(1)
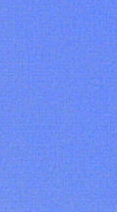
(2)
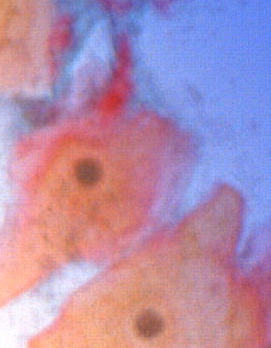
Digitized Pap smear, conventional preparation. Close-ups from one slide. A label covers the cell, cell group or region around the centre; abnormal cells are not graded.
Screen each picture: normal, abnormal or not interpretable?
Image 1: unsuitable for assessment
Image 2: no epithelial abnormality (NILM)